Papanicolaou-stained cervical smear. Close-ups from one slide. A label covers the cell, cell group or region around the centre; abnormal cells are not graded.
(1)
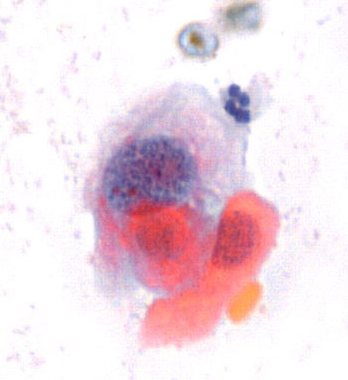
Interpretation: not interpretable.
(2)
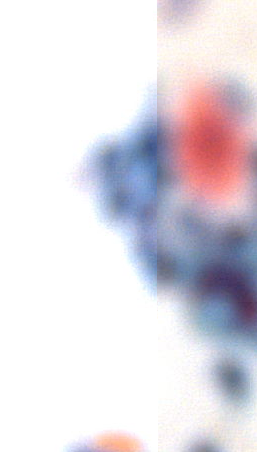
Interpretation: not interpretable.
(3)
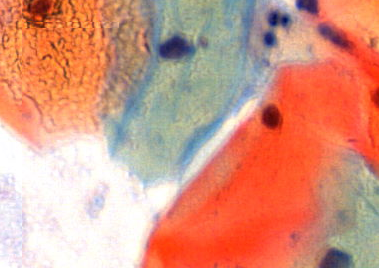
Interpretation: not interpretable.
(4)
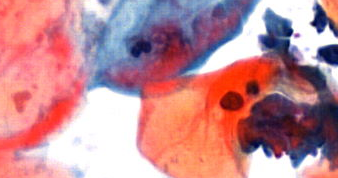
No epithelial abnormality (NILM).
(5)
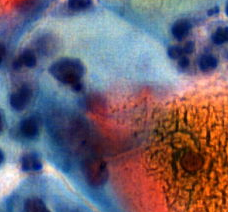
Not interpretable.